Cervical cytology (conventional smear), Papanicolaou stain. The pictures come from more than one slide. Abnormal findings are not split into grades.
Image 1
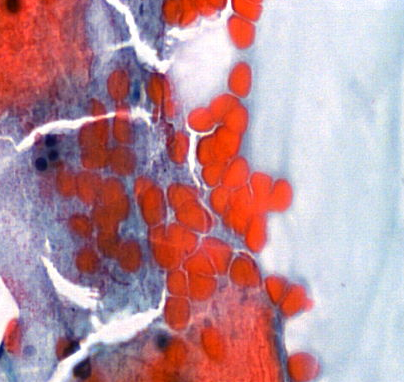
Seen here: not interpretable.
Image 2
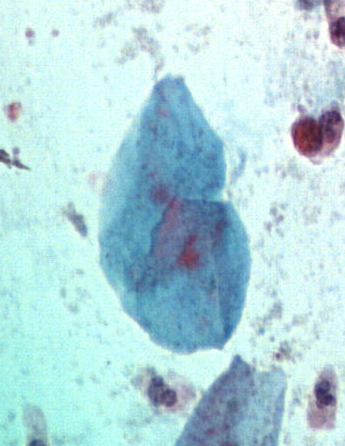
Seen here: normal, NILM.
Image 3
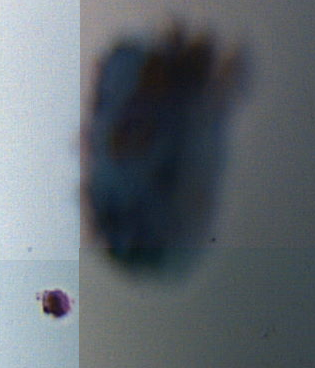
Read as not interpretable.
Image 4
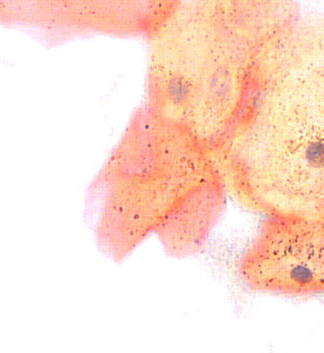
Not interpretable.